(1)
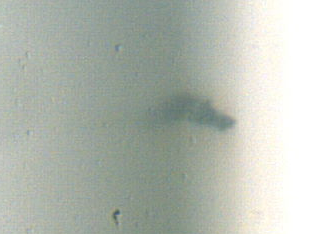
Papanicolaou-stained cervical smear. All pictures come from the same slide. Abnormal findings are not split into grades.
Classified as not suitable for evaluation.
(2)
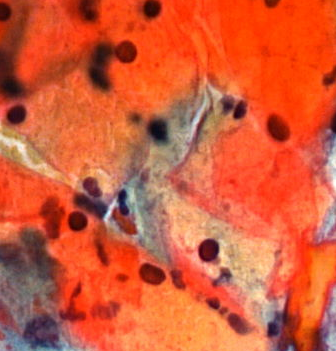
Seen here: normal cells (NILM).
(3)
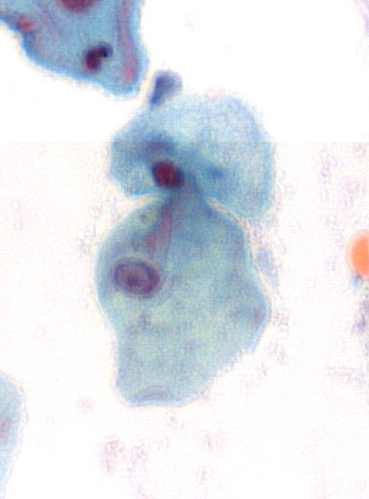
Seen here: not suitable for evaluation.